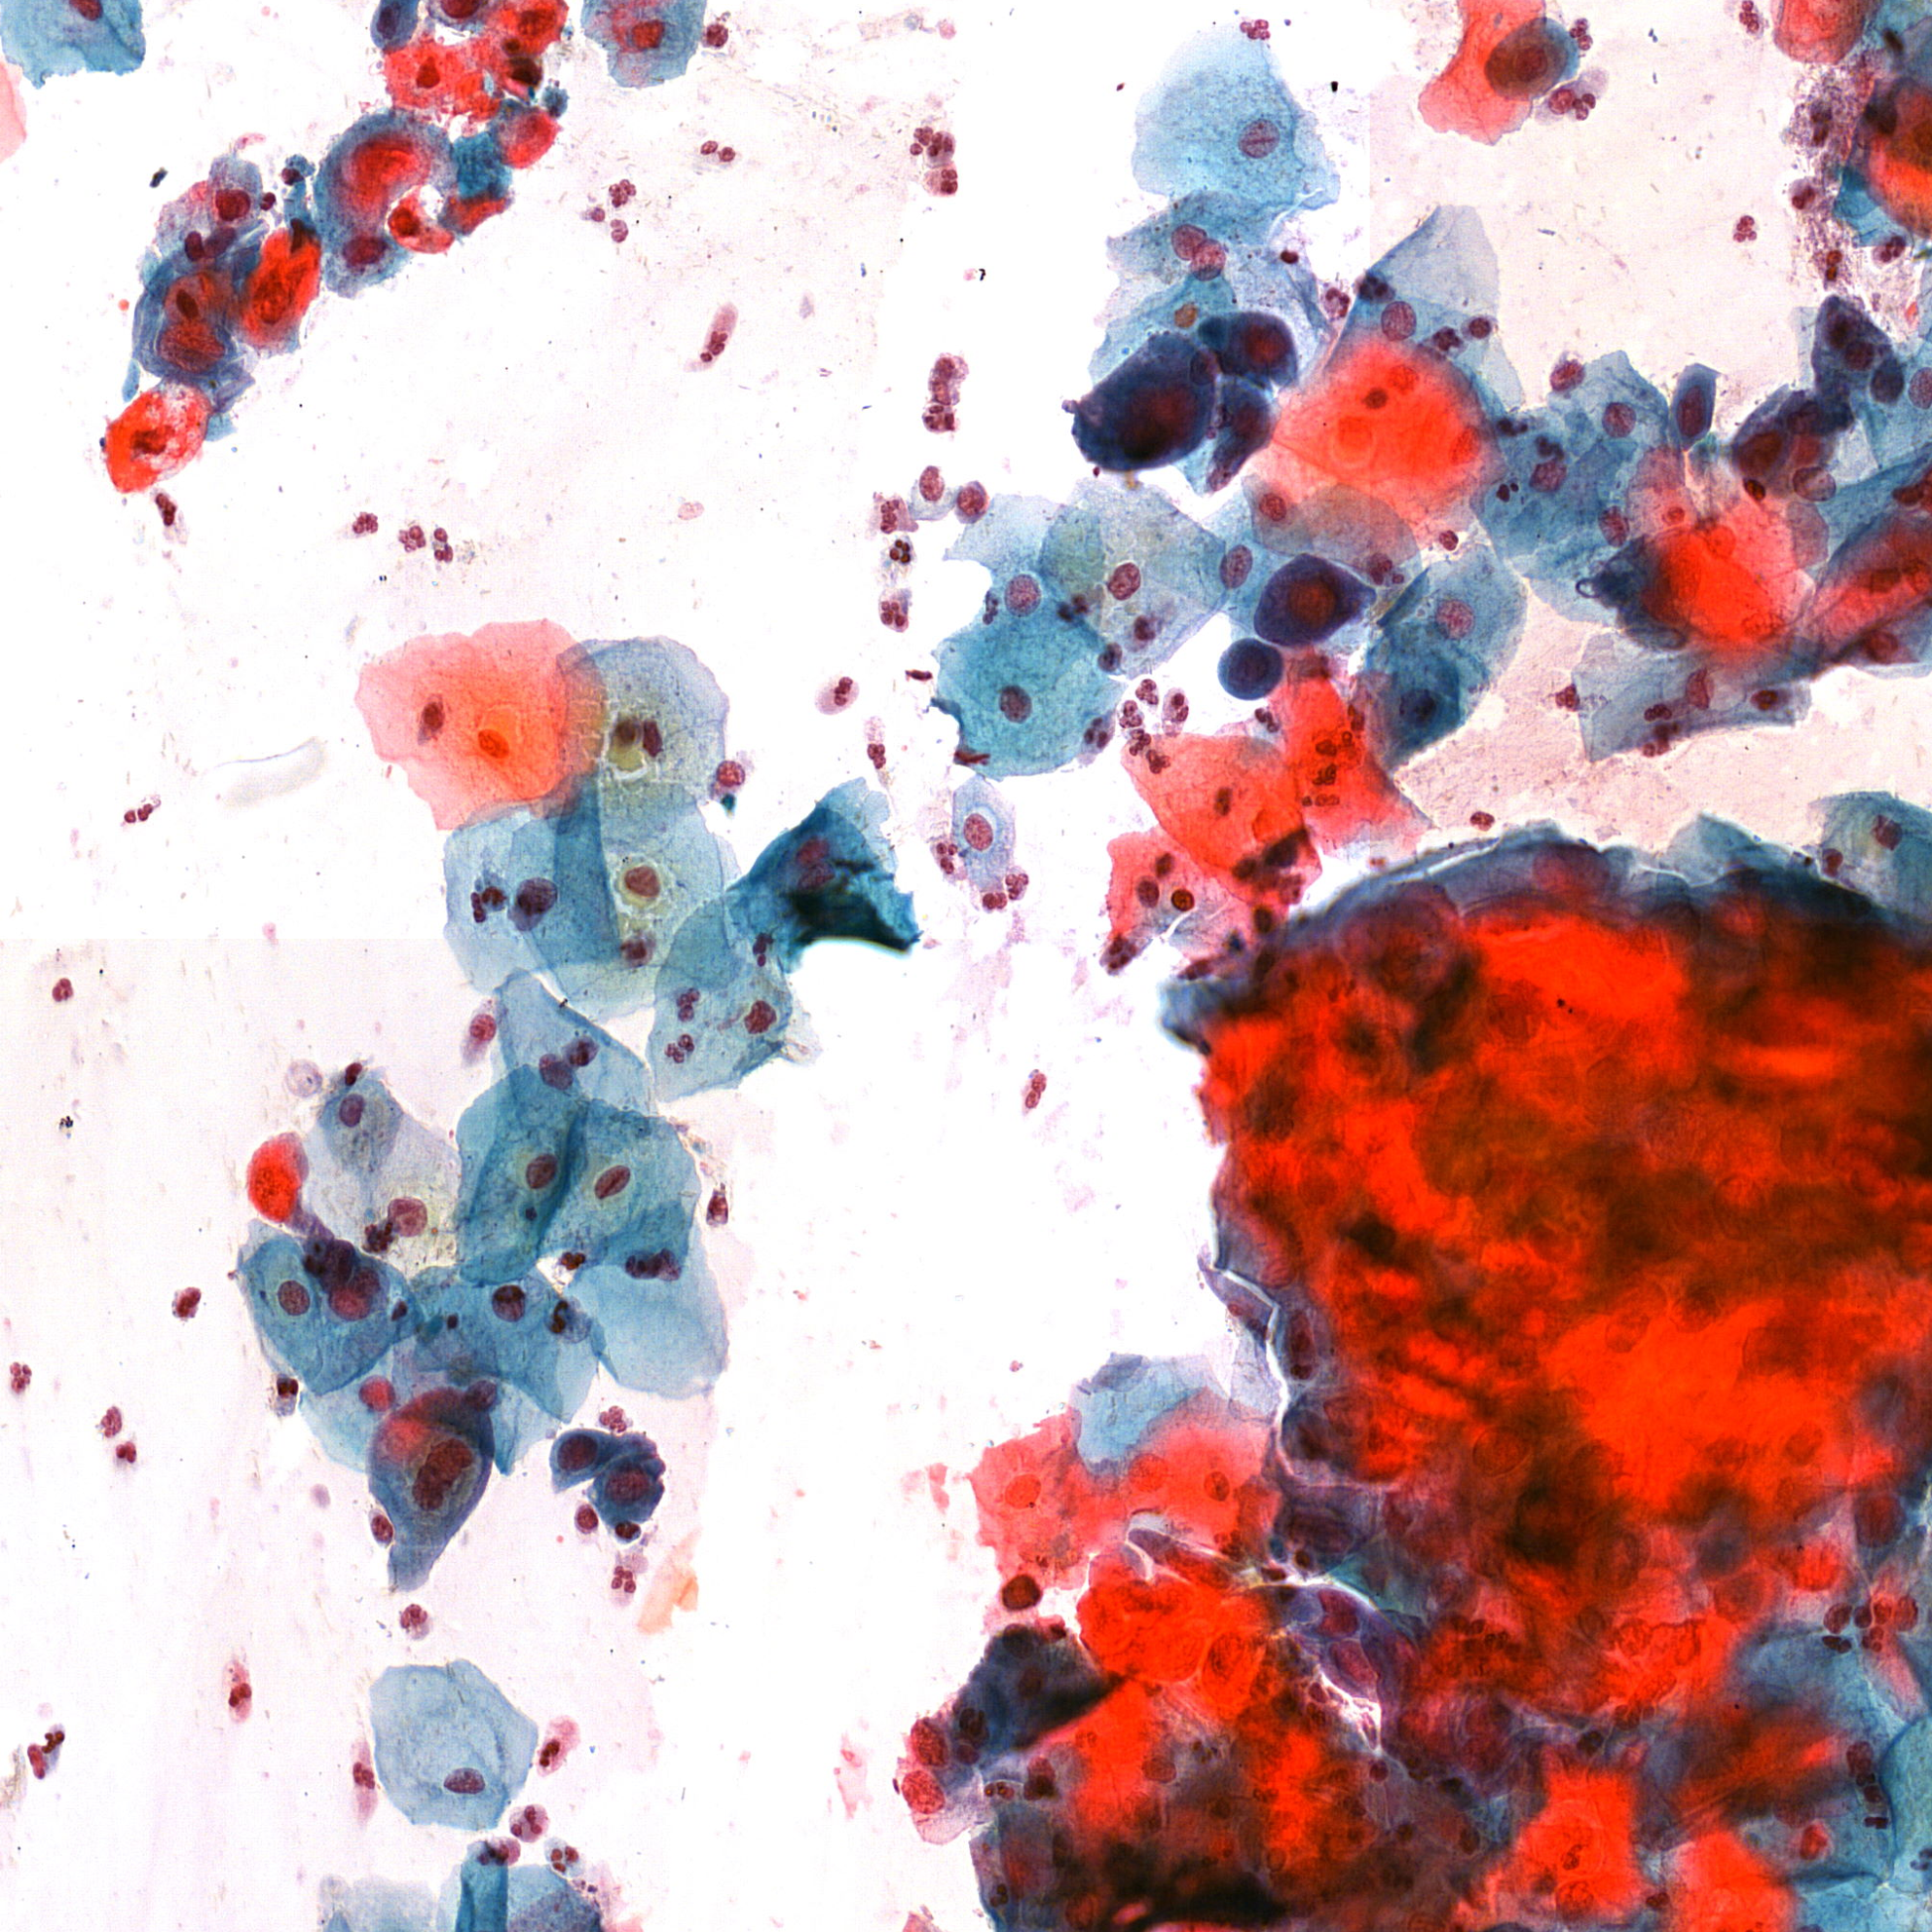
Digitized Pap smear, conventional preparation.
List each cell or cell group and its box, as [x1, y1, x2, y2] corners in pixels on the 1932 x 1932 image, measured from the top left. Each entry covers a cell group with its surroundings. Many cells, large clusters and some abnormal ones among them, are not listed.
1. Normal cells (NILM): [1739, 451, 1932, 780]
2. Normal cells (NILM): [280, 1568, 621, 1915]